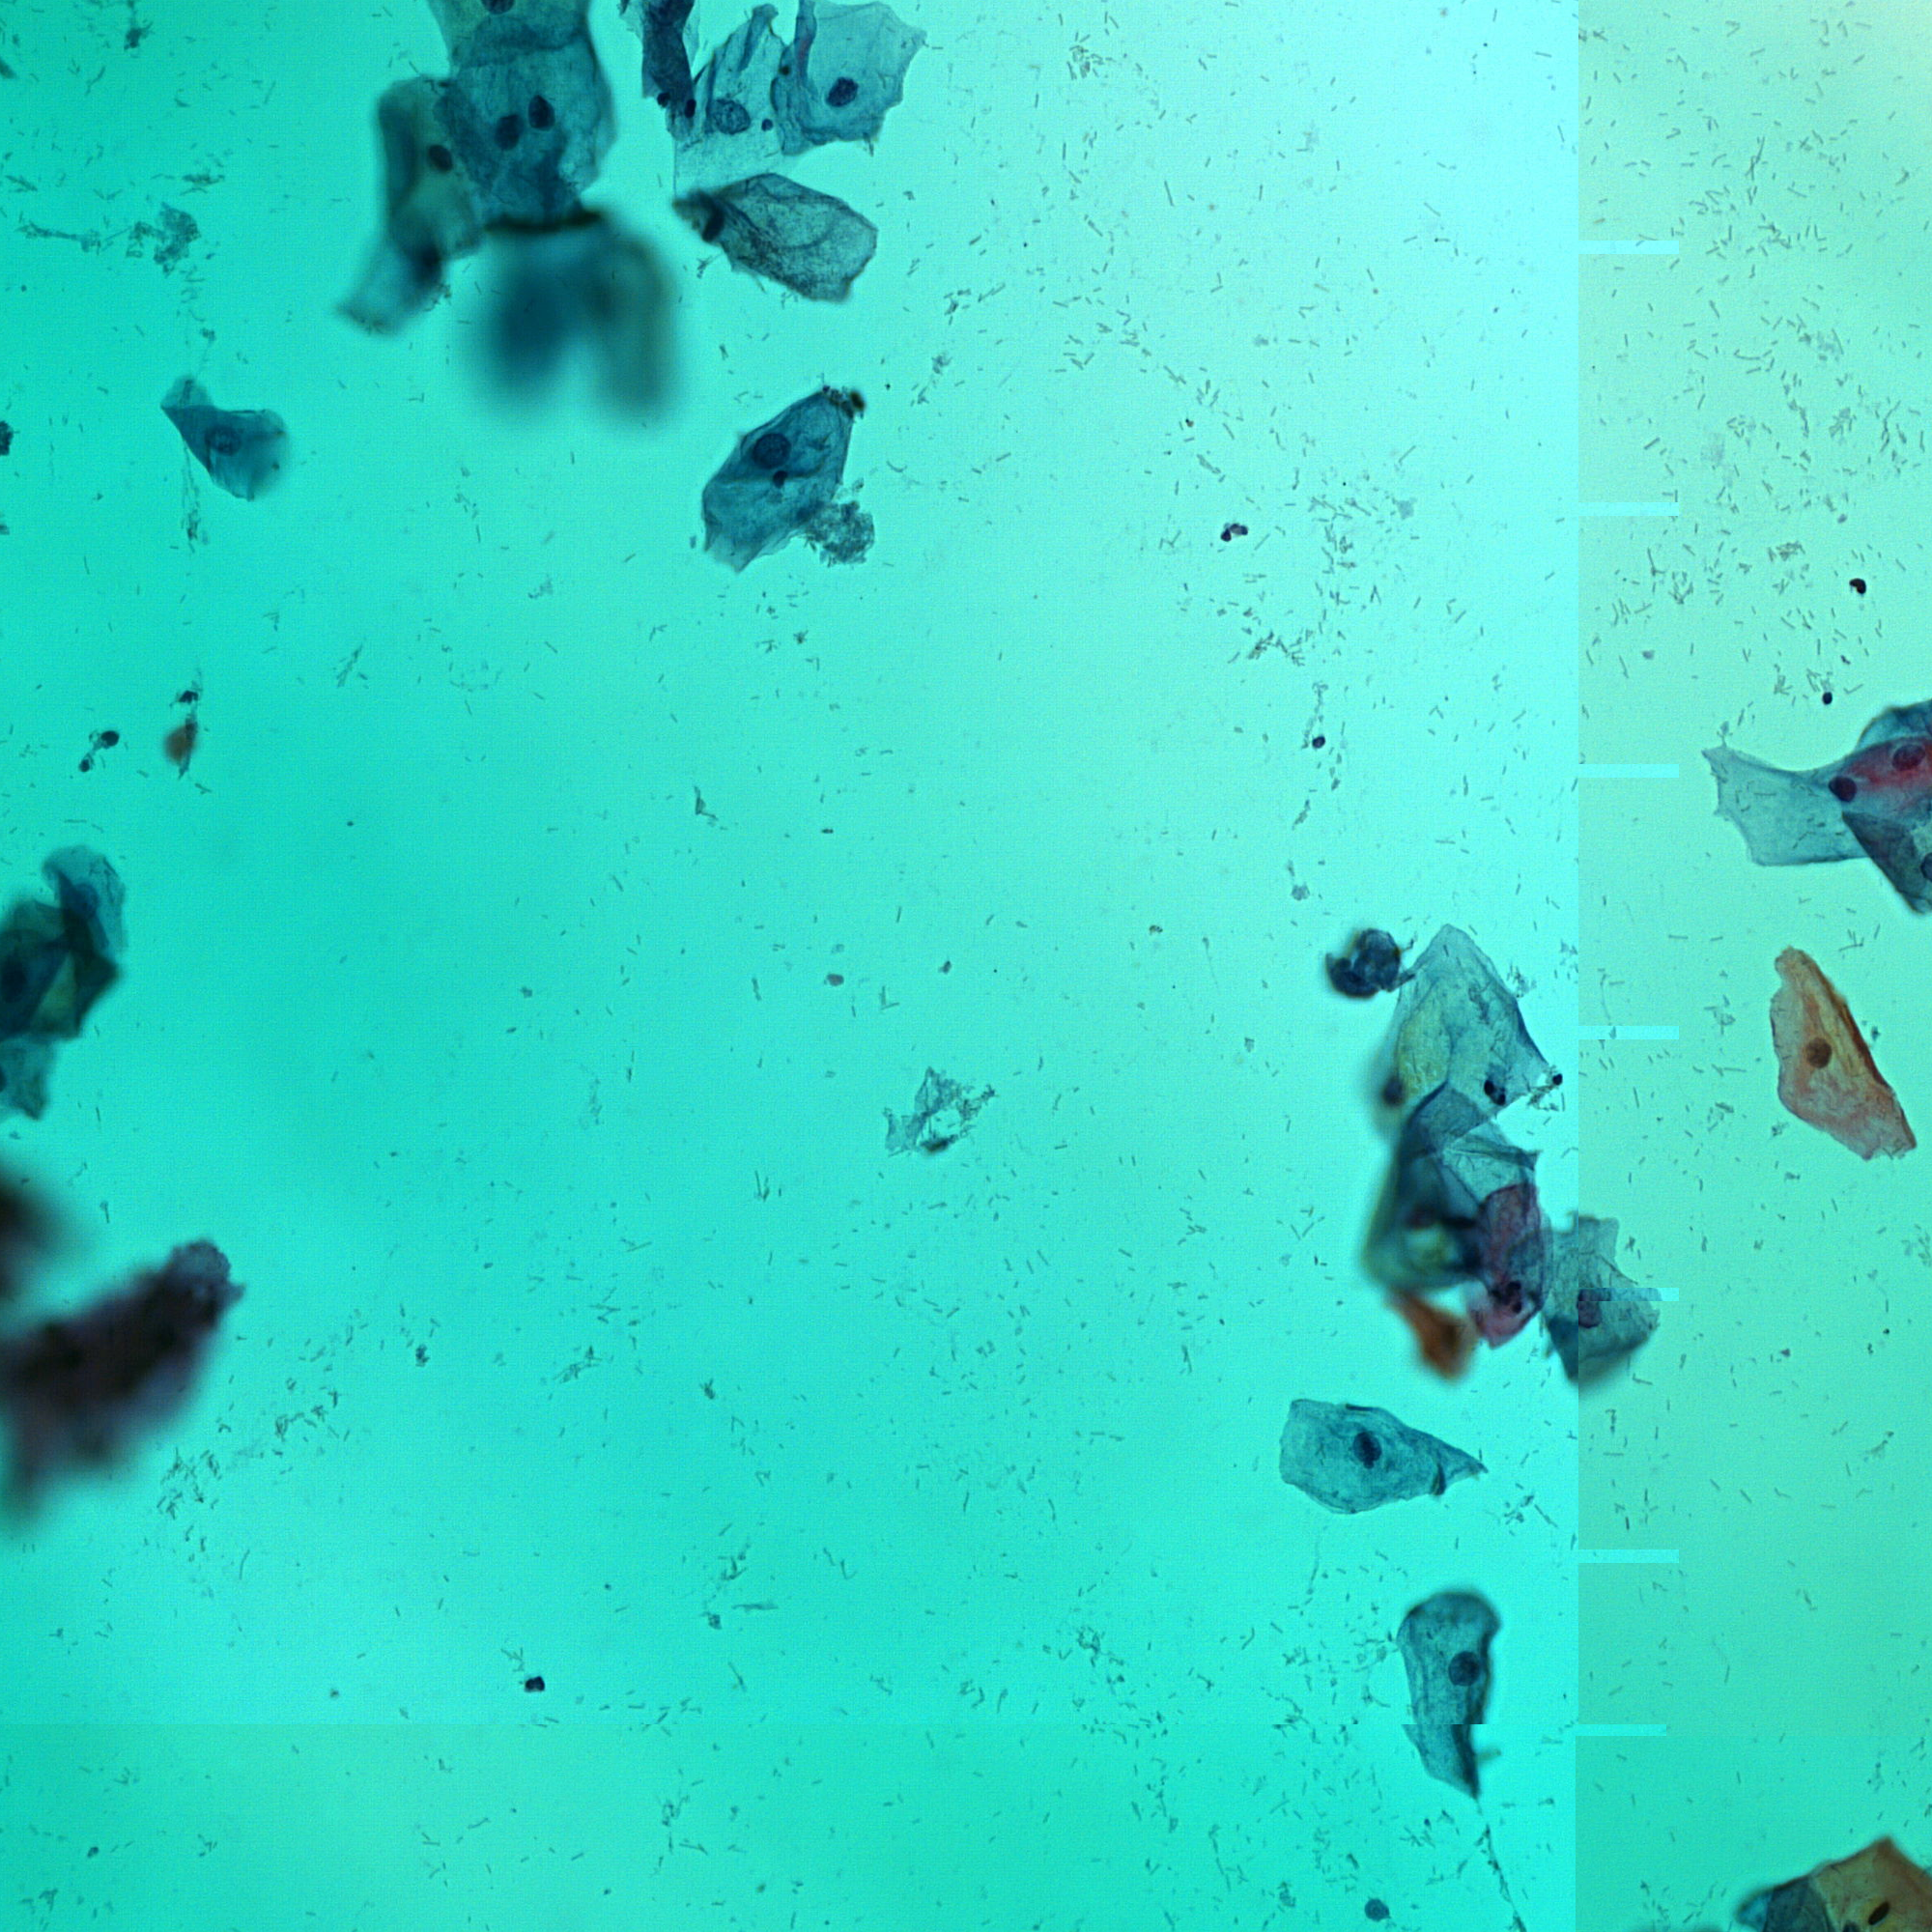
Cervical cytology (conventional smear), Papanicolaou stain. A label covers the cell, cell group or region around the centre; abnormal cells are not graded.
Seen here: not suitable for evaluation.